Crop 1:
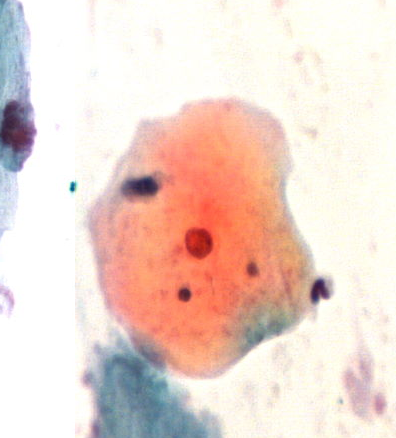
Conventional Pap smear, Papanicolaou stain, scanned with a 20x objective.
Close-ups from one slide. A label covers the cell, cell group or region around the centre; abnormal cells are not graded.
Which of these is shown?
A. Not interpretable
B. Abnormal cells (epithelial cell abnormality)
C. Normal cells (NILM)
C. Normal cells (NILM)
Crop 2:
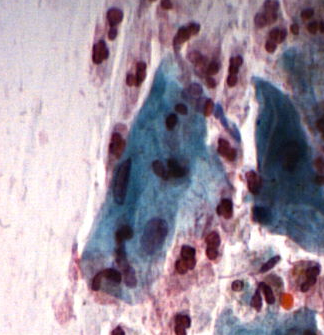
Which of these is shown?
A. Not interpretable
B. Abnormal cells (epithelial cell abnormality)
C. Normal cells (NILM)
C. Normal cells (NILM)
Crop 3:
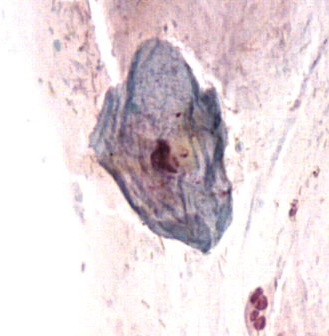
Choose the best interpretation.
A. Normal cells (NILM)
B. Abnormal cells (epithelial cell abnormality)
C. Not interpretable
A. Normal cells (NILM)